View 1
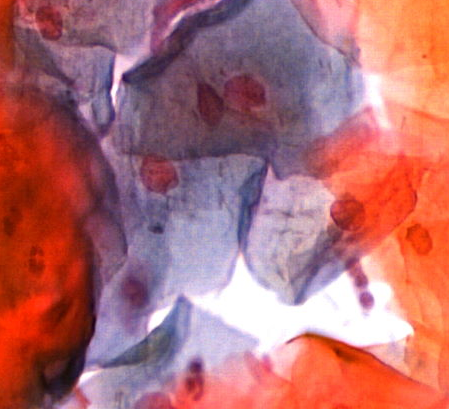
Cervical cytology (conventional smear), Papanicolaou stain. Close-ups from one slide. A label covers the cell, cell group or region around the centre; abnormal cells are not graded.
Negative for intraepithelial lesion or malignancy (NILM).
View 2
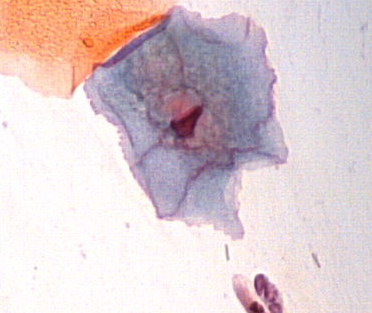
Seen here: negative for intraepithelial lesion or malignancy (NILM).
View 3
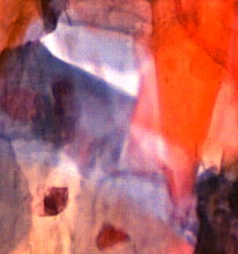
Classified as unsuitable for assessment.
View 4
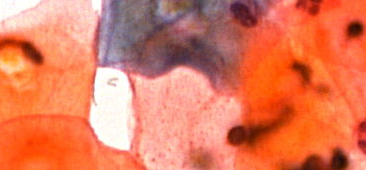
Read as unsuitable for assessment.
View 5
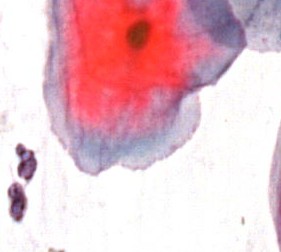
Interpretation: unsuitable for assessment.
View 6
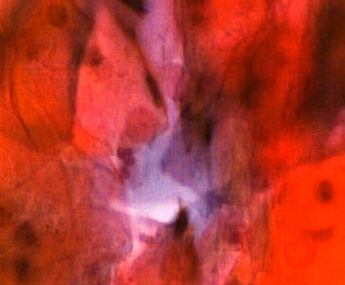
Interpretation: unsuitable for assessment.